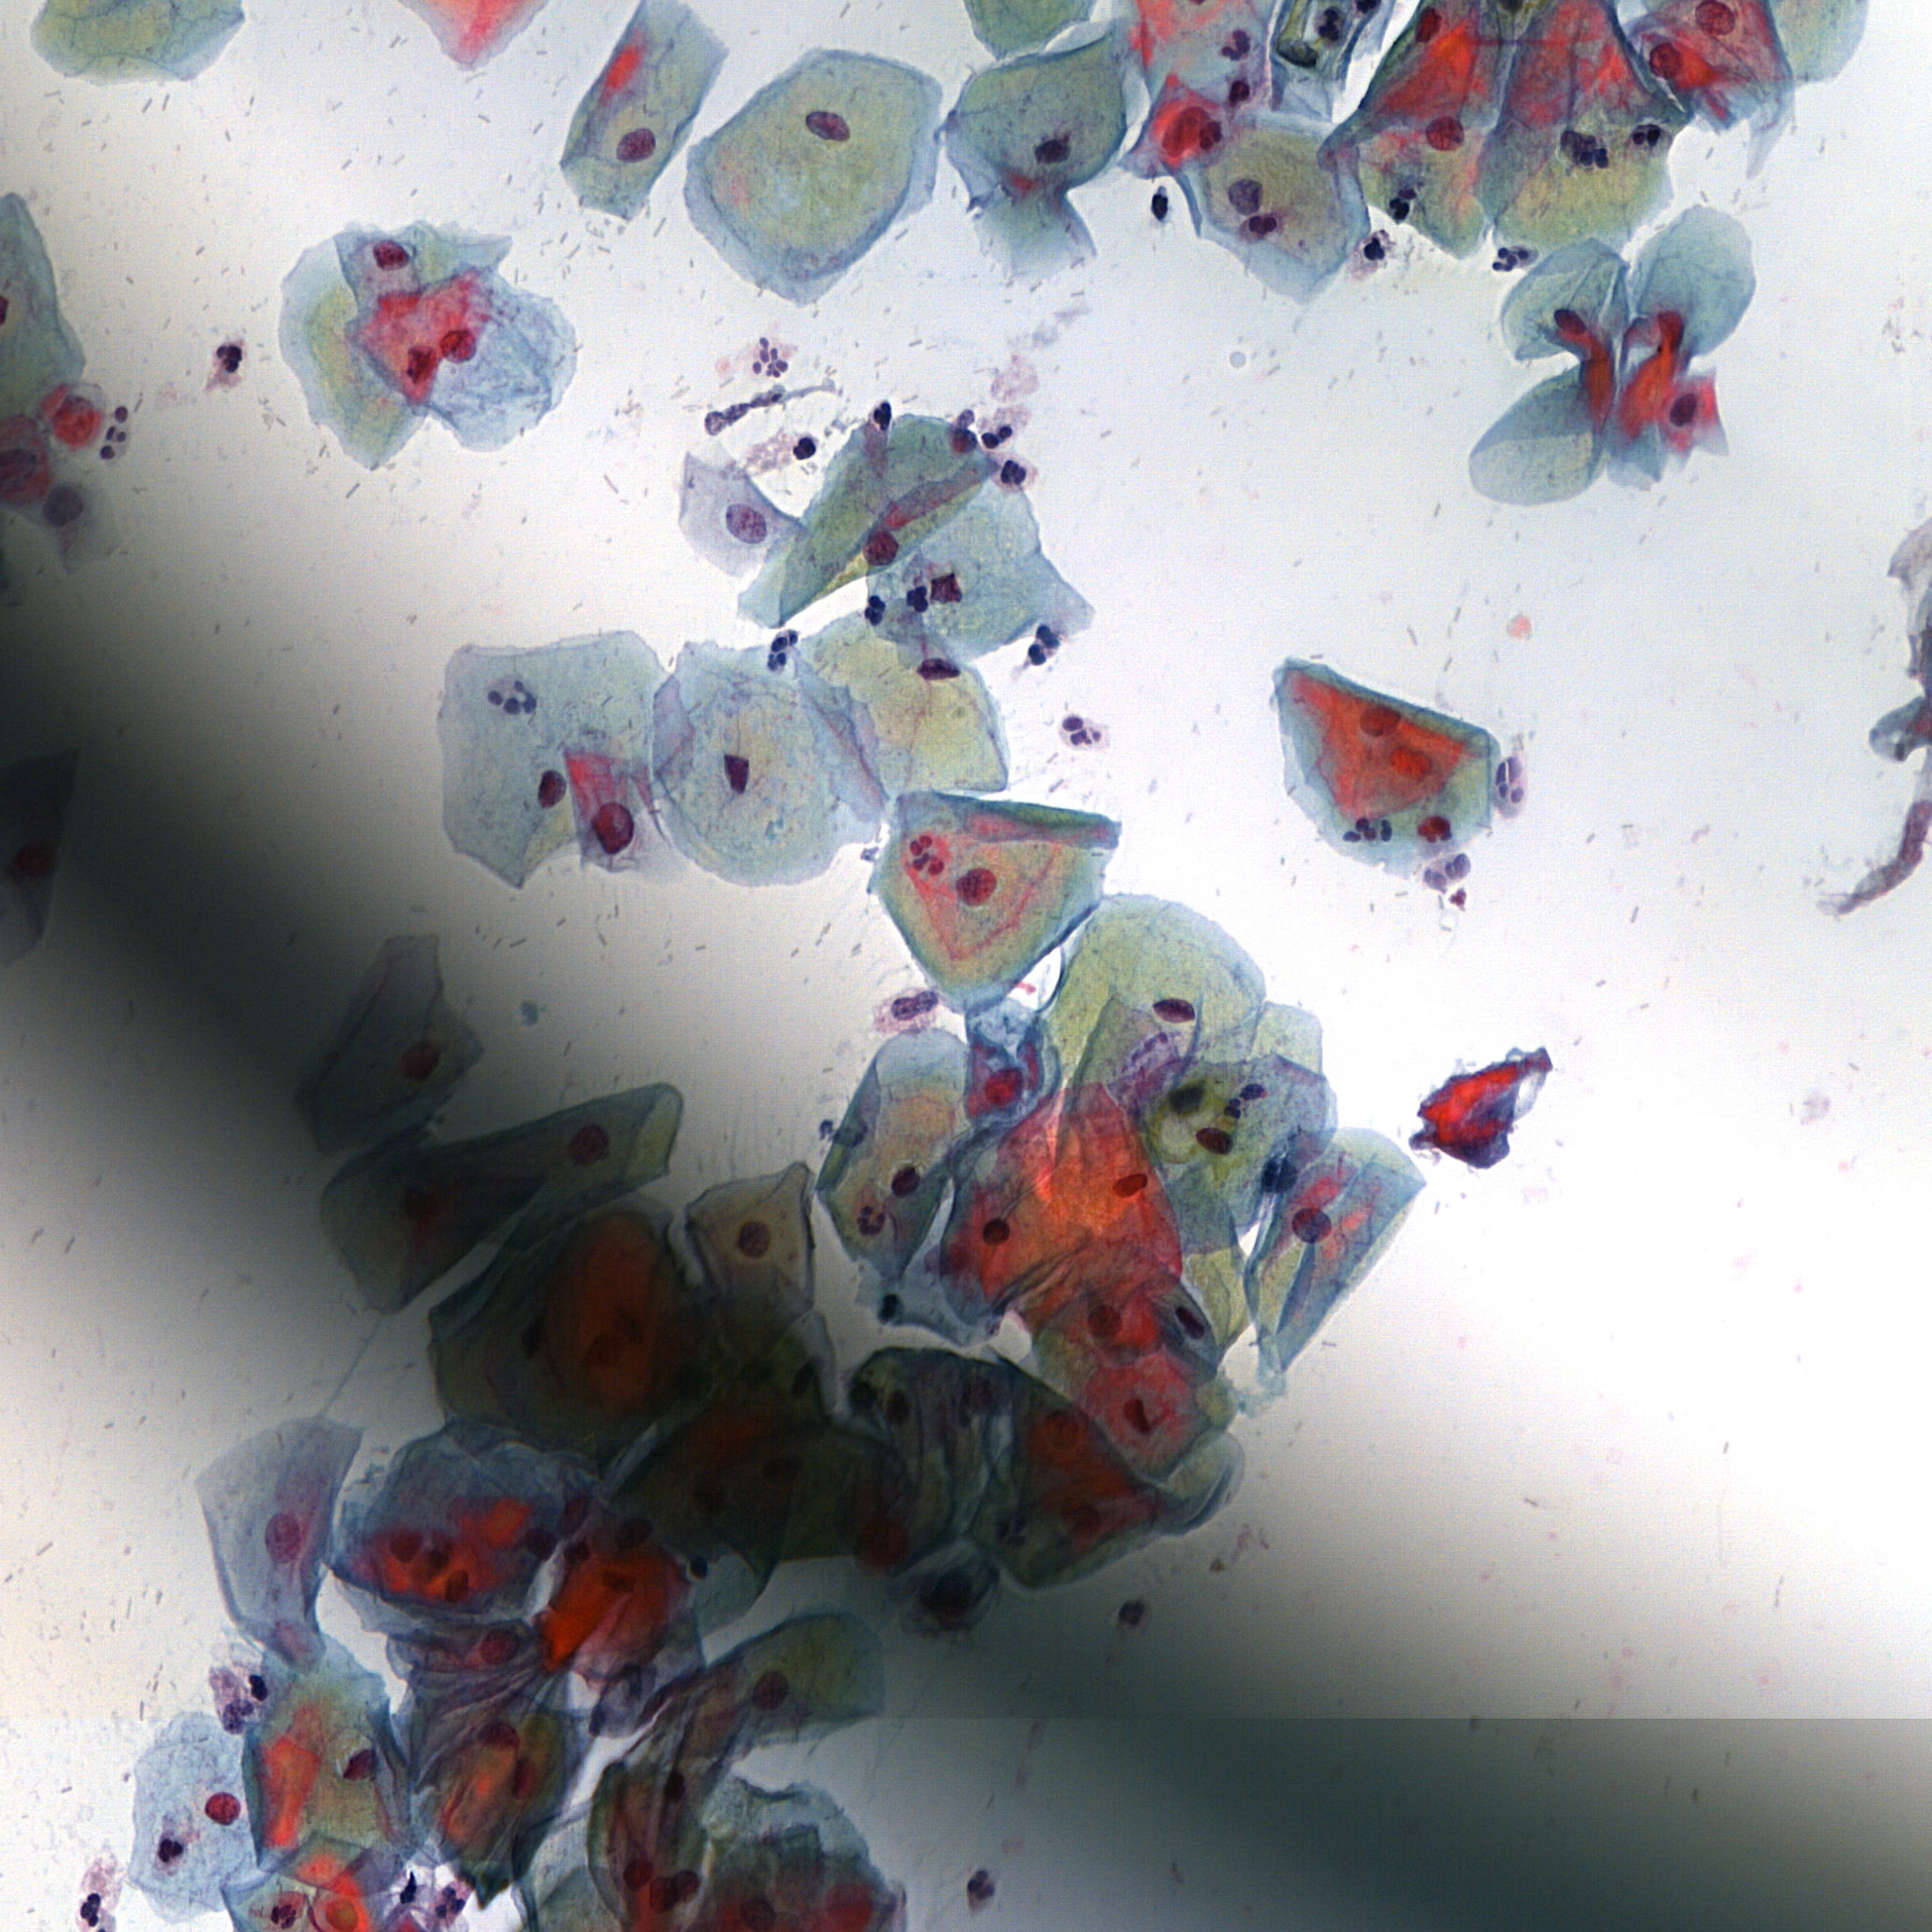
Cervical cytology (conventional smear), Papanicolaou stain.
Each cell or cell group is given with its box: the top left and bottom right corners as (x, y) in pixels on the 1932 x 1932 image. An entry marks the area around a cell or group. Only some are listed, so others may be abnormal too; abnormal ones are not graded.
Not suitable for evaluation: (790, 1259), (1124, 1528); (1230, 1631), (1648, 1894)